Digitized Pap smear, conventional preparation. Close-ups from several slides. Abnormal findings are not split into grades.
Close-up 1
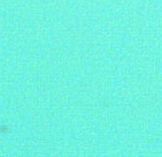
Interpretation: not interpretable.
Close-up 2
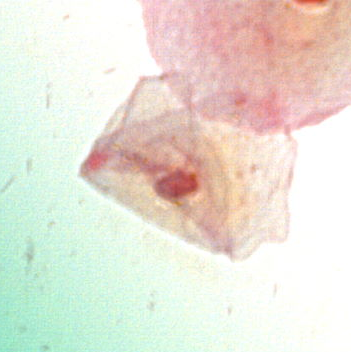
Not interpretable.
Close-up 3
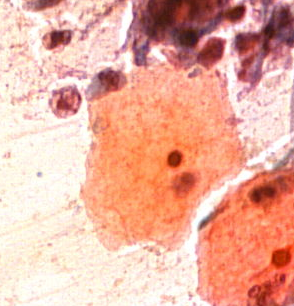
Negative for intraepithelial lesion or malignancy (NILM).
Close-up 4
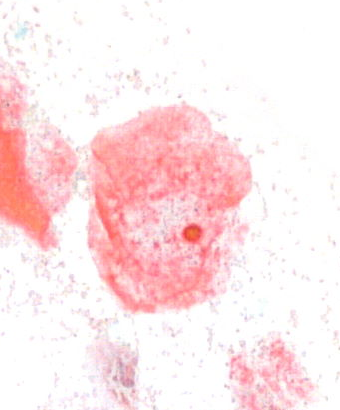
Not interpretable.
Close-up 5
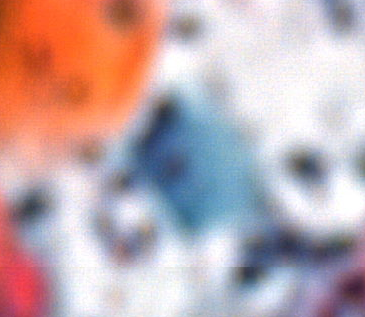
Not interpretable.